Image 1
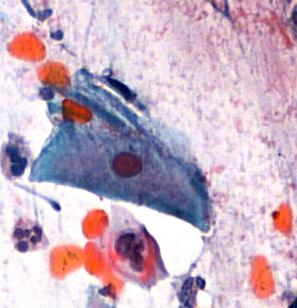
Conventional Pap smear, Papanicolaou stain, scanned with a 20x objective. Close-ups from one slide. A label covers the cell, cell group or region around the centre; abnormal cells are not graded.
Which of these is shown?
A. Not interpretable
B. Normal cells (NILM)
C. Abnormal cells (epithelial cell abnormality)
B. Normal cells (NILM)
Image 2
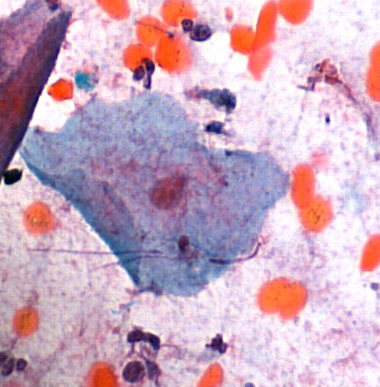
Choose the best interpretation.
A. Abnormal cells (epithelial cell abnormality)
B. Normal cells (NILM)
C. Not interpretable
B. Normal cells (NILM)
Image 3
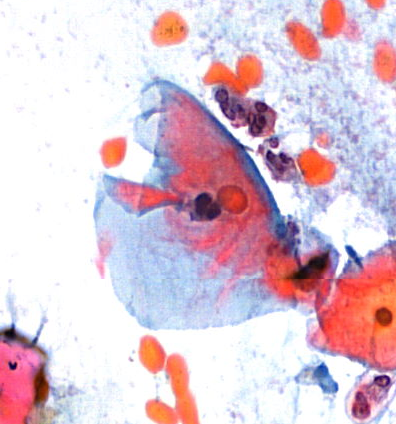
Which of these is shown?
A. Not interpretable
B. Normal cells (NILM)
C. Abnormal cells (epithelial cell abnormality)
B. Normal cells (NILM)